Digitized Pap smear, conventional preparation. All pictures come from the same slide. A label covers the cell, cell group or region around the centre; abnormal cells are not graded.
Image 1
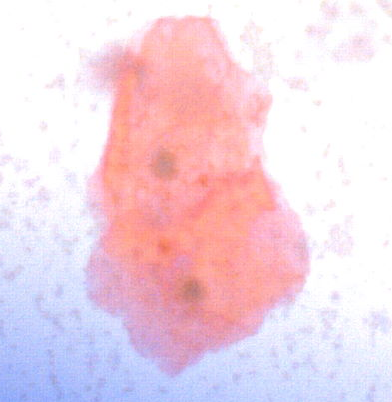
Seen here: normal, NILM.
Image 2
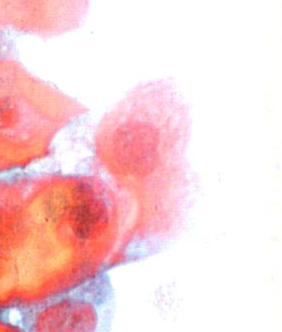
Read as normal, NILM.
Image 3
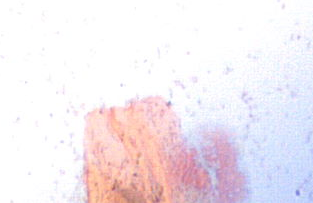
Not suitable for evaluation.
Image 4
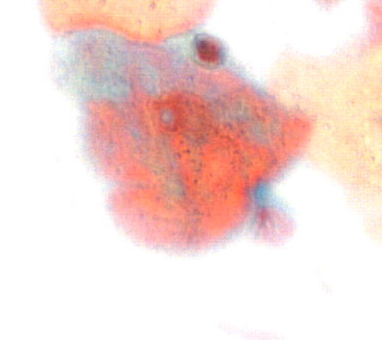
Seen here: not suitable for evaluation.
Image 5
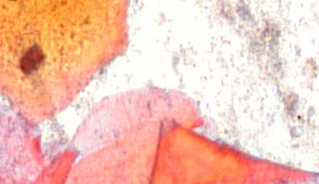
Not suitable for evaluation.